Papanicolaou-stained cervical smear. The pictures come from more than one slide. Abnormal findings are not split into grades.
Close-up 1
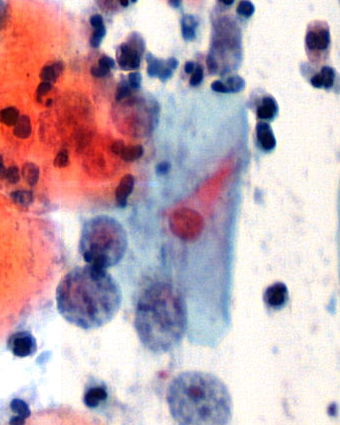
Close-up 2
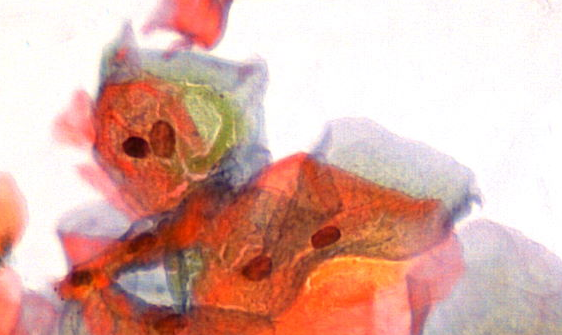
Close-up 1: epithelial cell abnormality
Close-up 2: normal, NILM